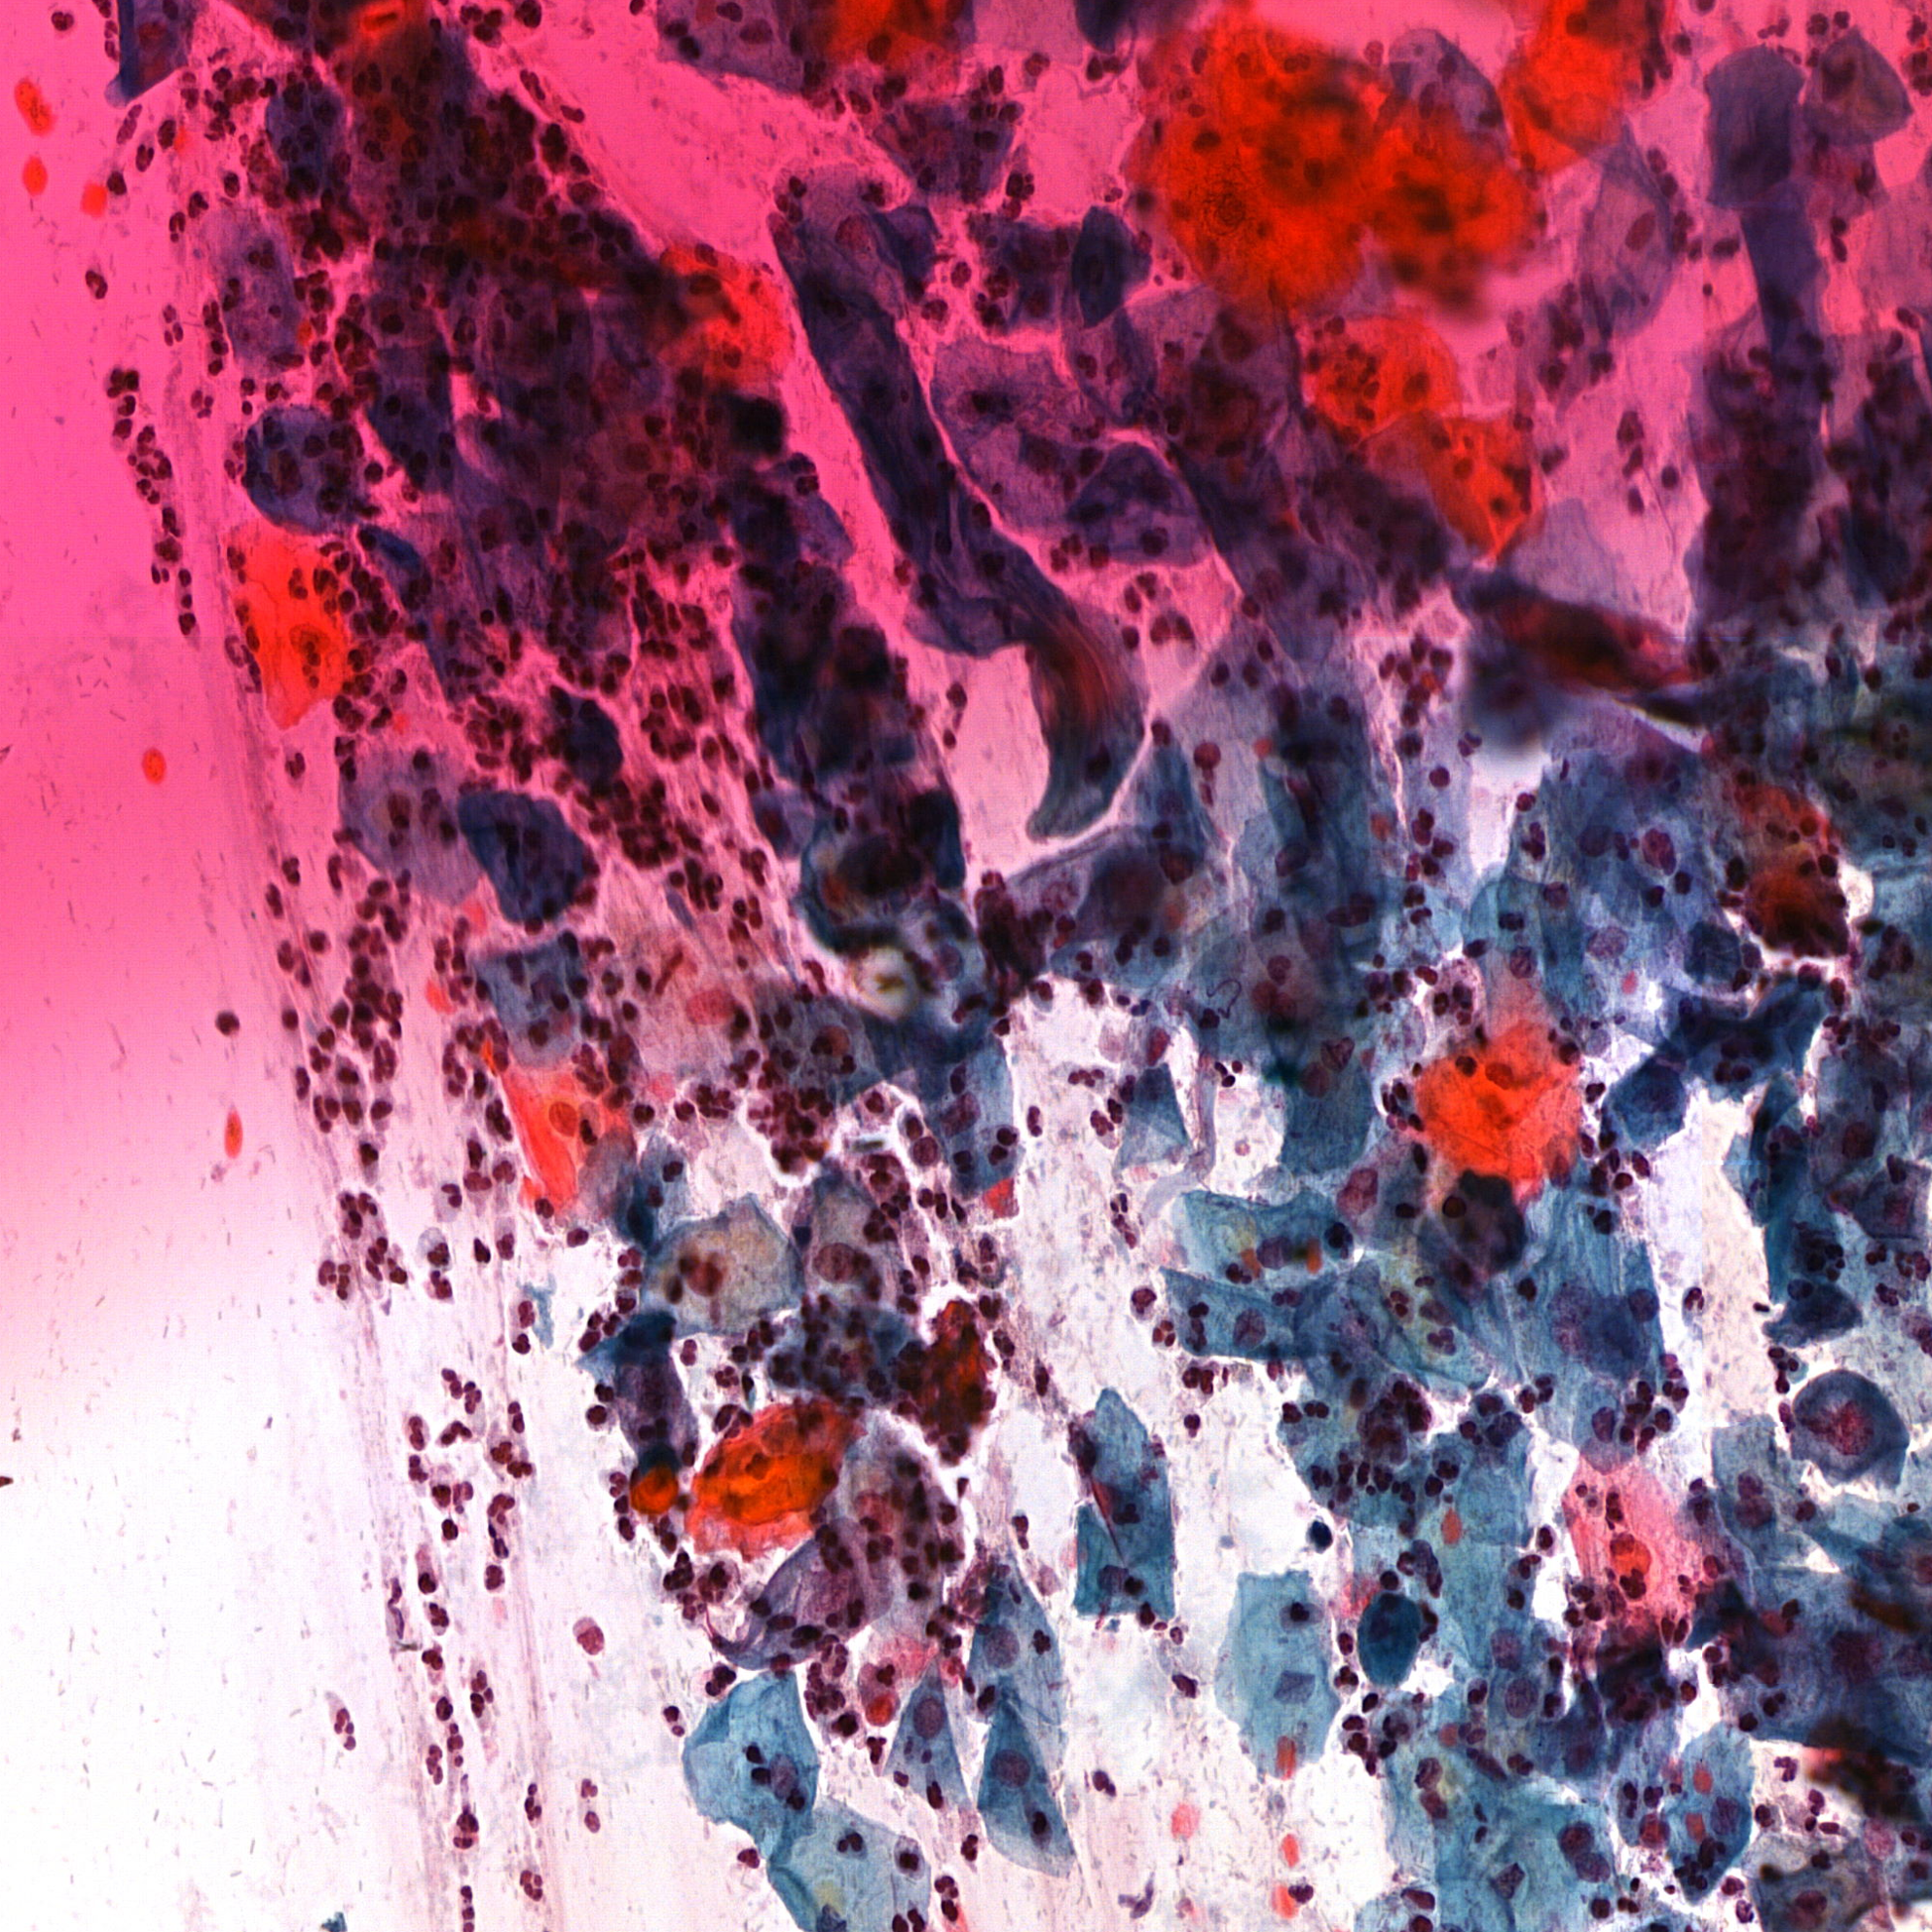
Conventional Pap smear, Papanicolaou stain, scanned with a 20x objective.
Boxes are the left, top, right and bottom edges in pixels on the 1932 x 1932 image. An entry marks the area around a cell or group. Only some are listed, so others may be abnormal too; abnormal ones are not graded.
Normal cells (NILM) at left=1084, top=1111, right=1430, bottom=1438
Abnormal epithelial cells at left=1308, top=1603, right=1691, bottom=1932